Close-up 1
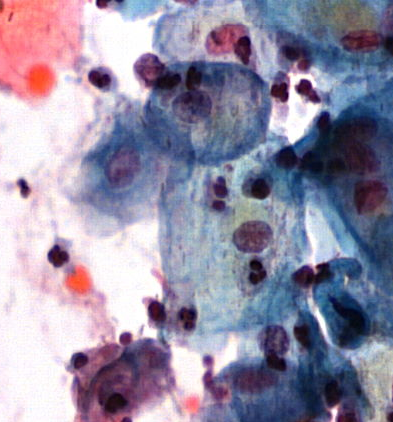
Conventional Pap smear, Papanicolaou stain, scanned with a 20x objective.
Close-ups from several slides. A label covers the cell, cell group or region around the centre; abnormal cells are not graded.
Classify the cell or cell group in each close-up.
Read as no epithelial abnormality (NILM).
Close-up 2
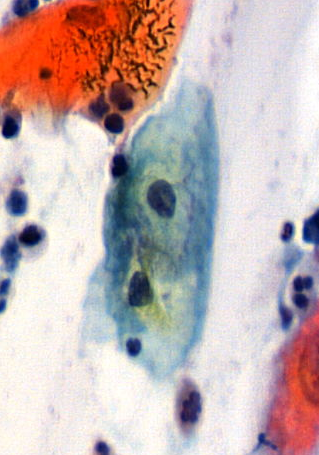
No epithelial abnormality (NILM).
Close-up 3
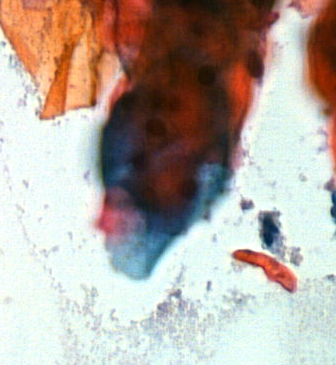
Not suitable for evaluation.
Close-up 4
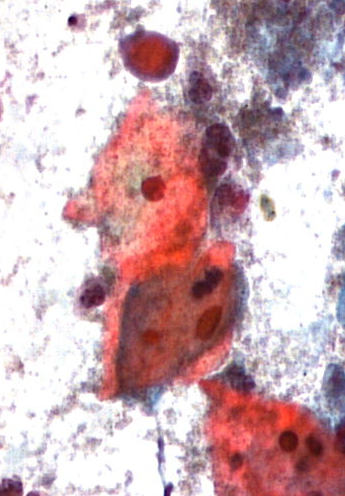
Interpretation: not suitable for evaluation.
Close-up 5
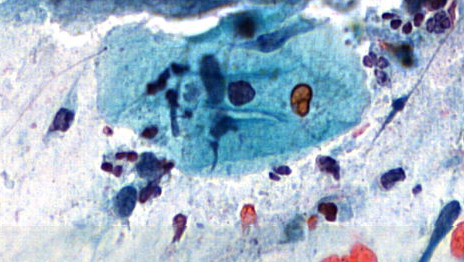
Read as no epithelial abnormality (NILM).
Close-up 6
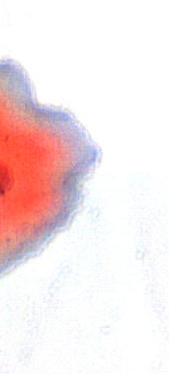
Read as not suitable for evaluation.
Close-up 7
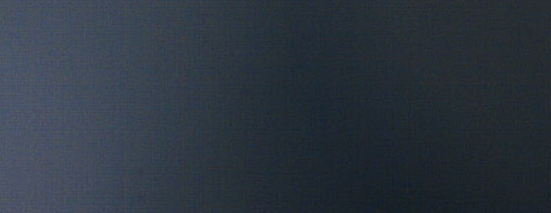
Interpretation: not suitable for evaluation.
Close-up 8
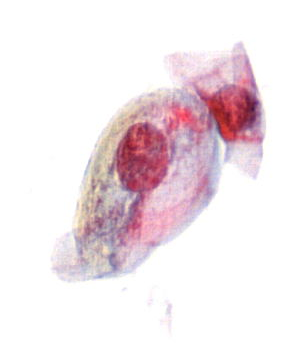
Abnormal cells (epithelial cell abnormality).